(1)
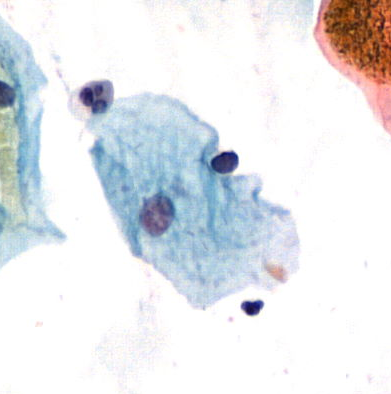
Conventional Pap smear, Papanicolaou stain, scanned with a 20x objective.
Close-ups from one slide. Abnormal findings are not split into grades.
Normal, NILM.
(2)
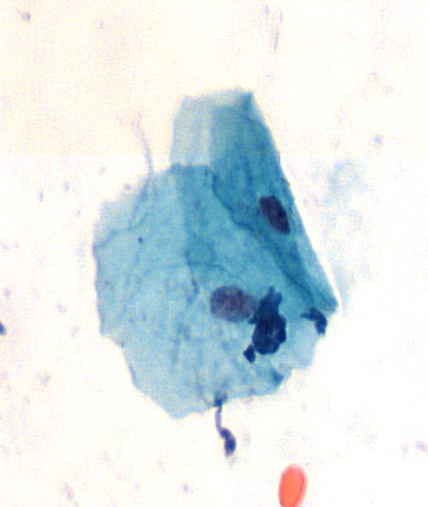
Seen here: normal, NILM.
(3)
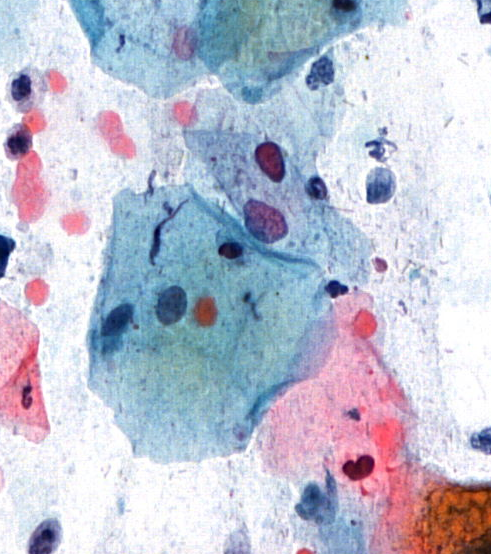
Normal, NILM.